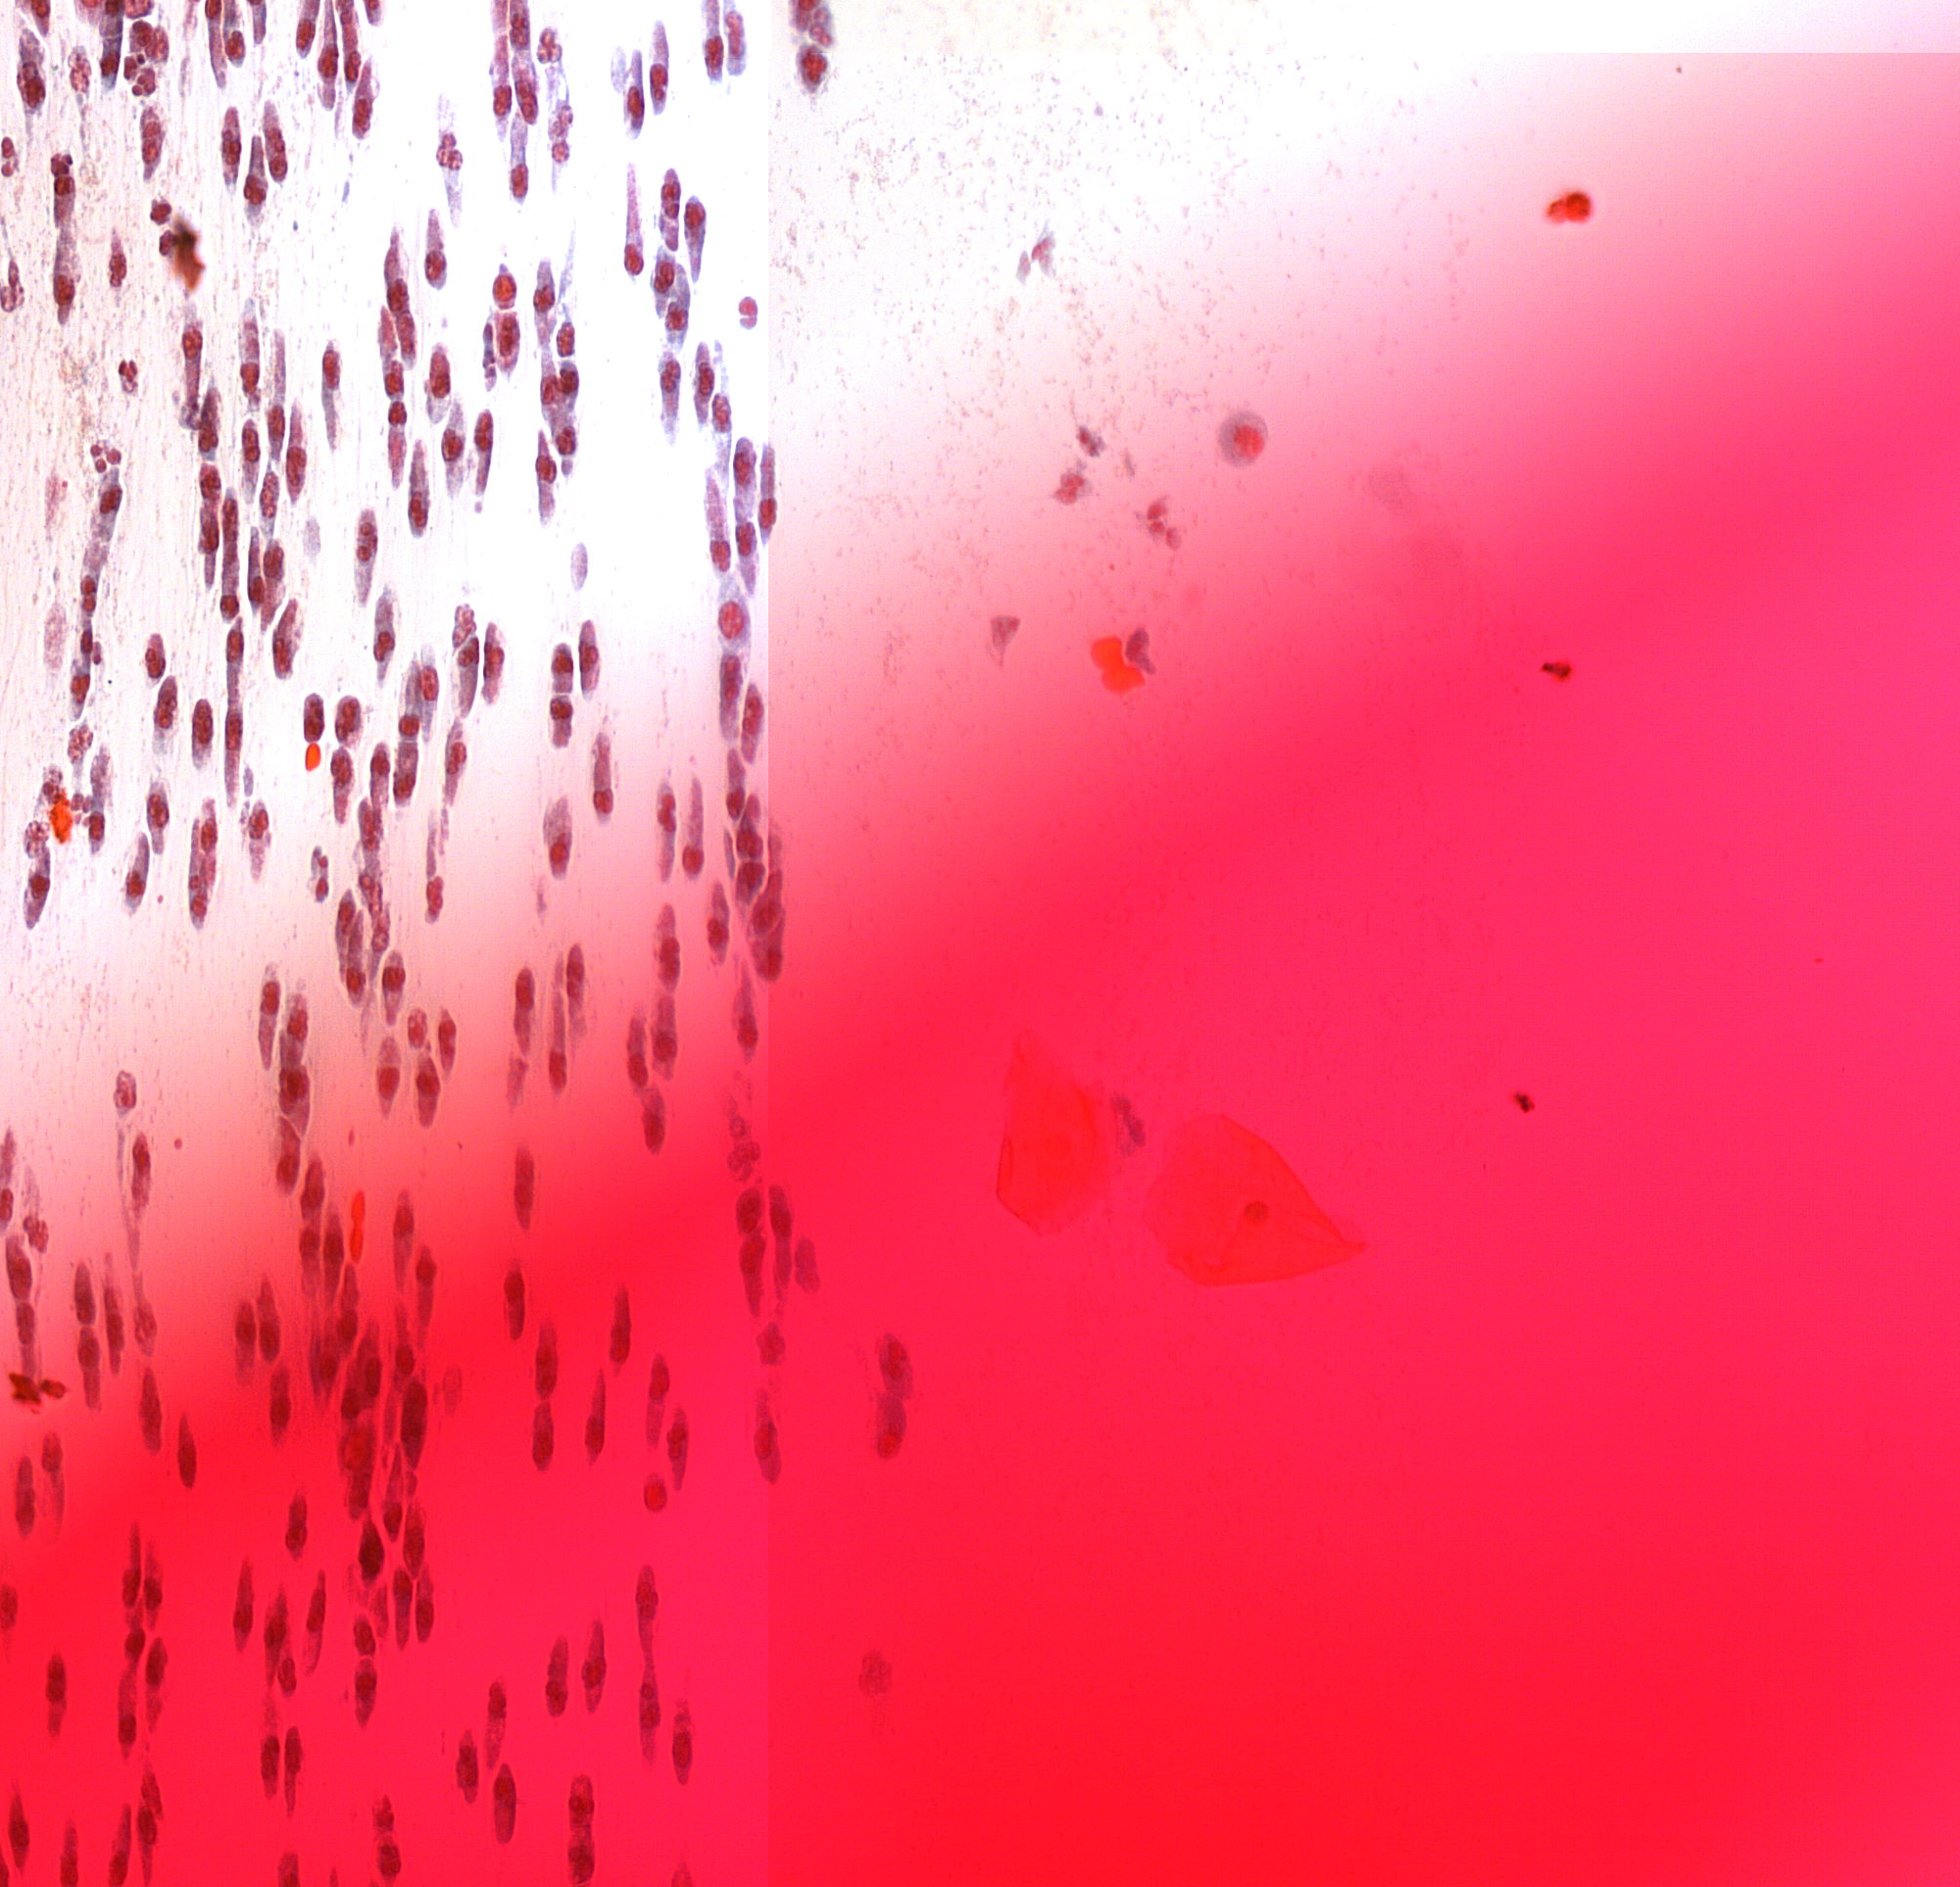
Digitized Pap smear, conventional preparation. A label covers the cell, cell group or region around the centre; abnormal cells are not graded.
Classified as not suitable for evaluation.